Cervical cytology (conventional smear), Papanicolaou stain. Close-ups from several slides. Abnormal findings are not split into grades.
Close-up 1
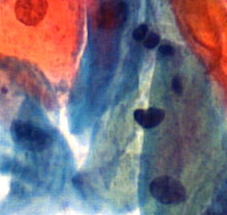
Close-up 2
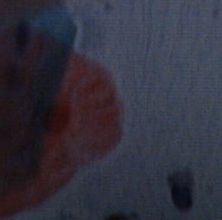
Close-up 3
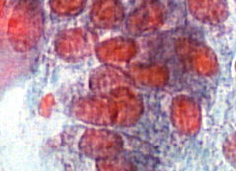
Close-up 1: not suitable for evaluation
Close-up 2: not suitable for evaluation
Close-up 3: no epithelial abnormality (NILM)